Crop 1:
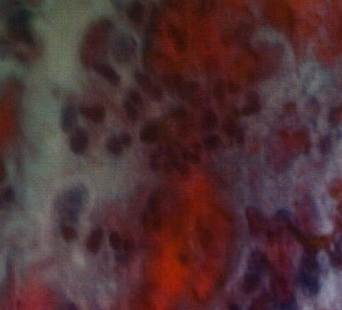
Conventional Pap smear, Papanicolaou stain, scanned with a 20x objective.
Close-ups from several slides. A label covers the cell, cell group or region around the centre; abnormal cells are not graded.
Interpretation: not suitable for evaluation.
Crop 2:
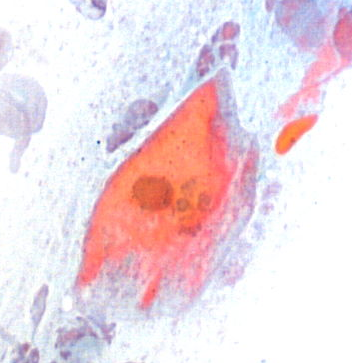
Classified as negative for intraepithelial lesion or malignancy (NILM).
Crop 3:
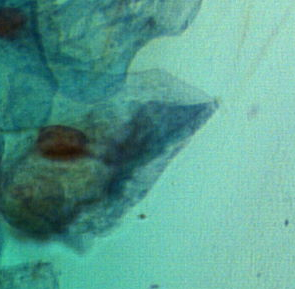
Read as not suitable for evaluation.